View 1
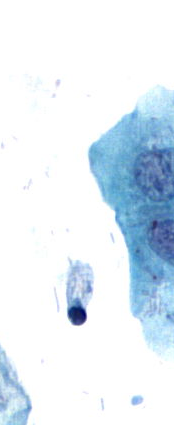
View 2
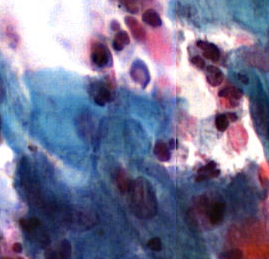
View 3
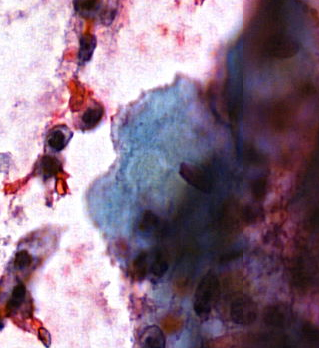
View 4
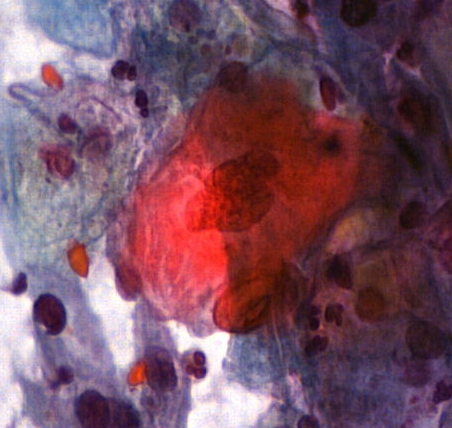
Digitized Pap smear, conventional preparation.
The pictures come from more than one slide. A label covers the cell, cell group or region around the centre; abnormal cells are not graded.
View 1: abnormal epithelial cells
View 2: normal, NILM
View 3: unsuitable for assessment
View 4: abnormal epithelial cells